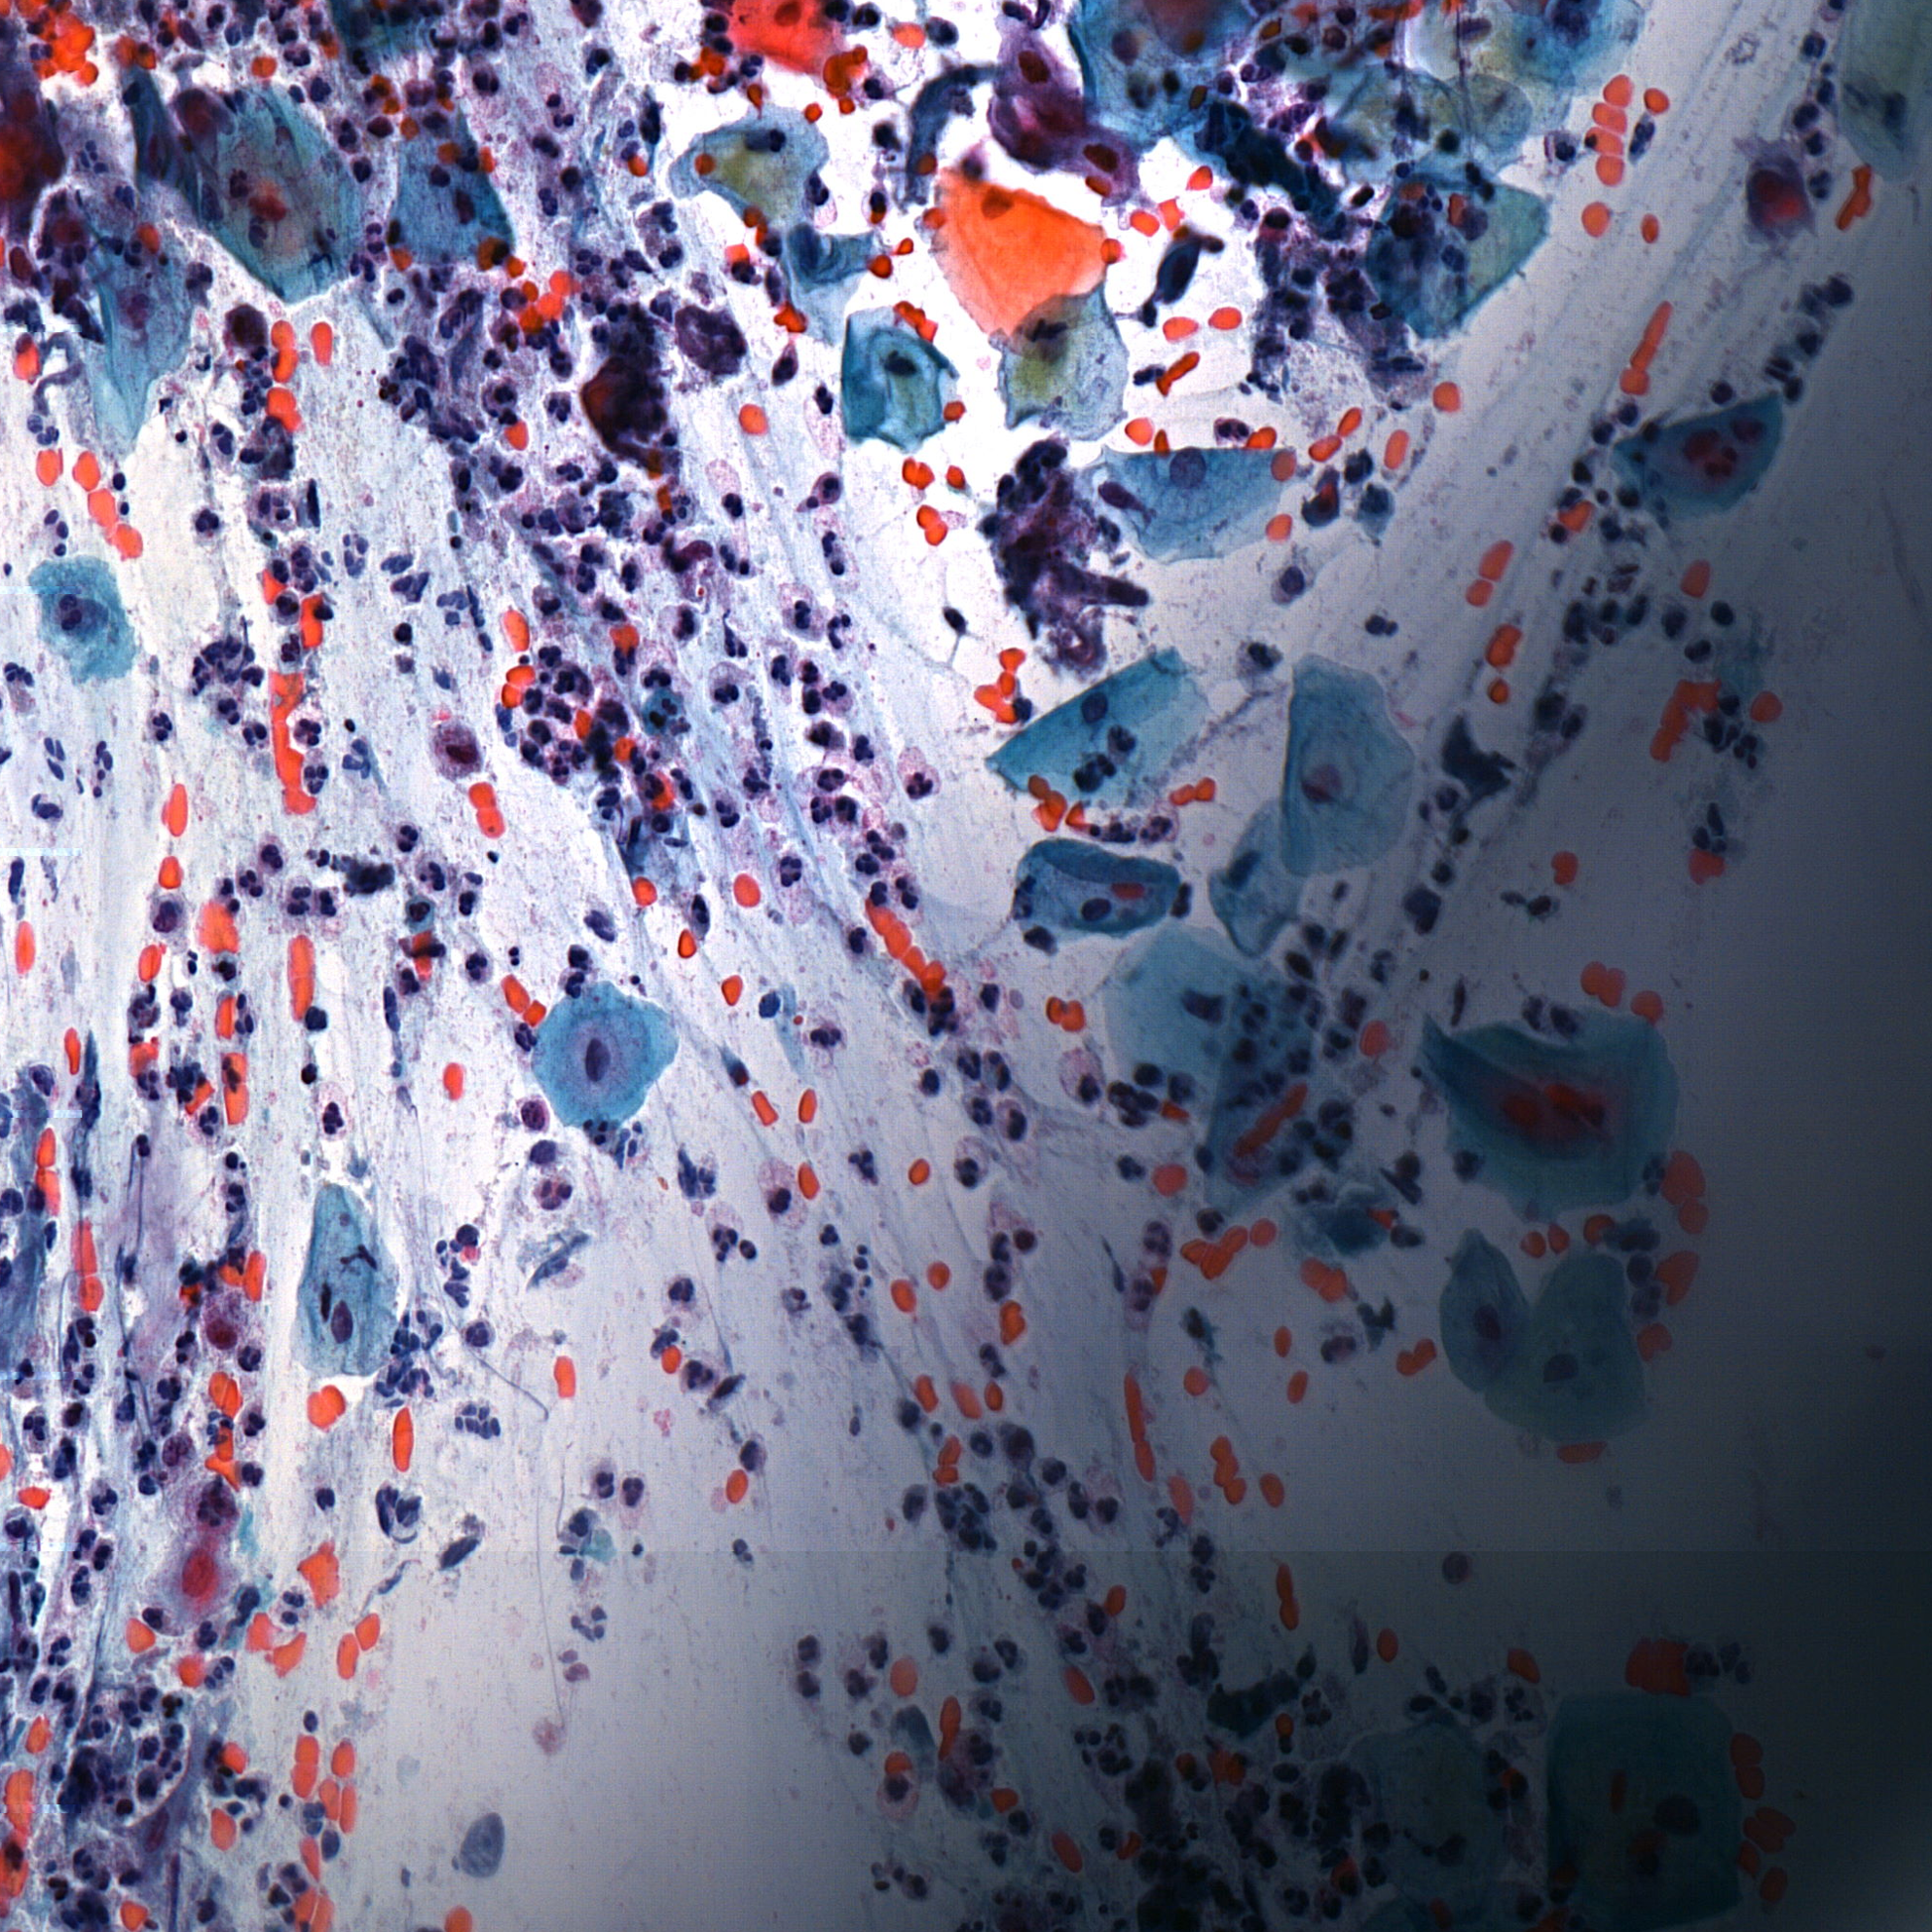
Papanicolaou-stained cervical smear.
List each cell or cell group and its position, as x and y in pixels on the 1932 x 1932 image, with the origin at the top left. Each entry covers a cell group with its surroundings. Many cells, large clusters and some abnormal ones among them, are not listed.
- x=795, y=38: normal cells (NILM)
- x=1433, y=241: normal cells (NILM)
- x=893, y=390: normal cells (NILM)
- x=66, y=619: normal cells (NILM)
- x=1107, y=732: normal cells (NILM)
- x=1235, y=886: normal cells (NILM)
- x=605, y=1063: normal cells (NILM)
- x=347, y=1282: normal cells (NILM)